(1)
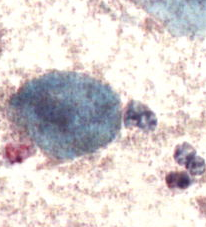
Digitized Pap smear, conventional preparation.
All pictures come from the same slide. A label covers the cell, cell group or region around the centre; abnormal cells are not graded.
Normal, NILM.
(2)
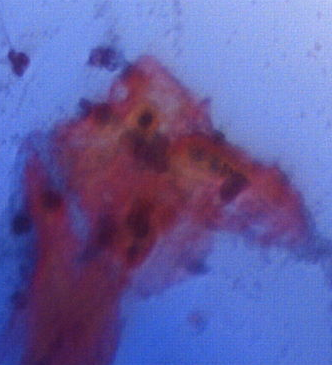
Seen here: not interpretable.
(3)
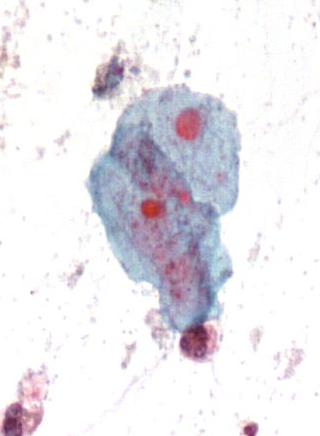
Seen here: normal, NILM.
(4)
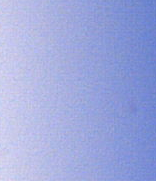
Interpretation: not interpretable.
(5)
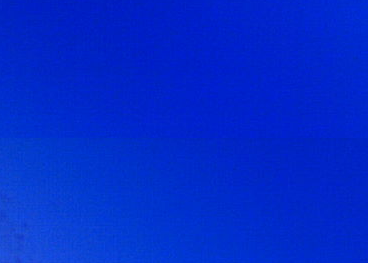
Not interpretable.